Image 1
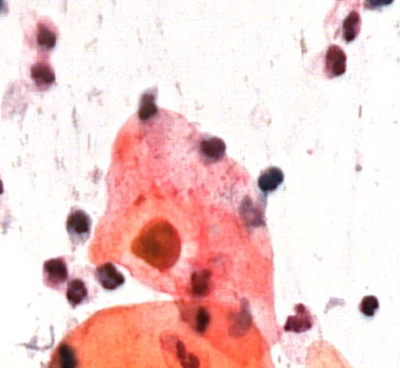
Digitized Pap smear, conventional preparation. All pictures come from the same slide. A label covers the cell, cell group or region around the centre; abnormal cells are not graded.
Screening result: epithelial cell abnormality
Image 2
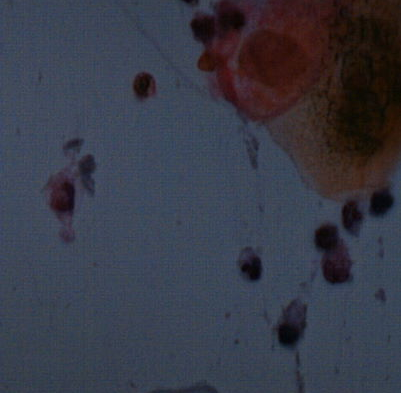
Screening result: epithelial cell abnormality
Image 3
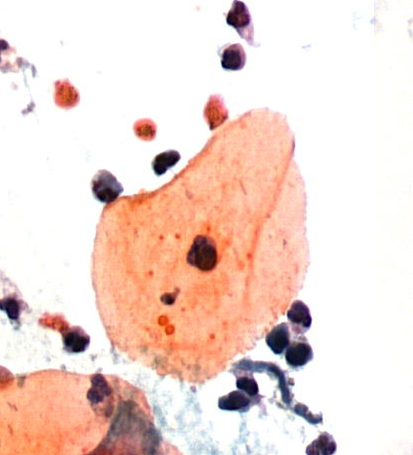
Screening result: normal cells (NILM)
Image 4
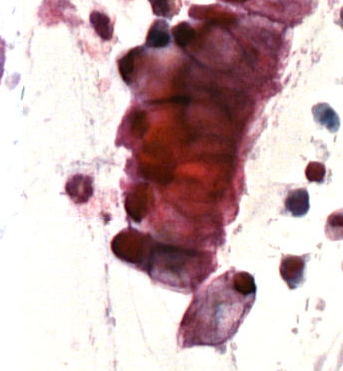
Screening result: normal cells (NILM)
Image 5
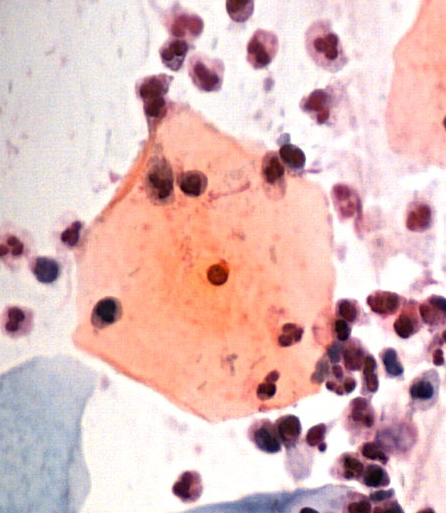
Screening result: normal cells (NILM)
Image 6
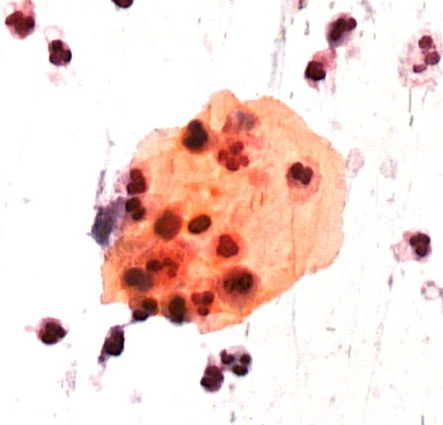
Screening result: normal cells (NILM)